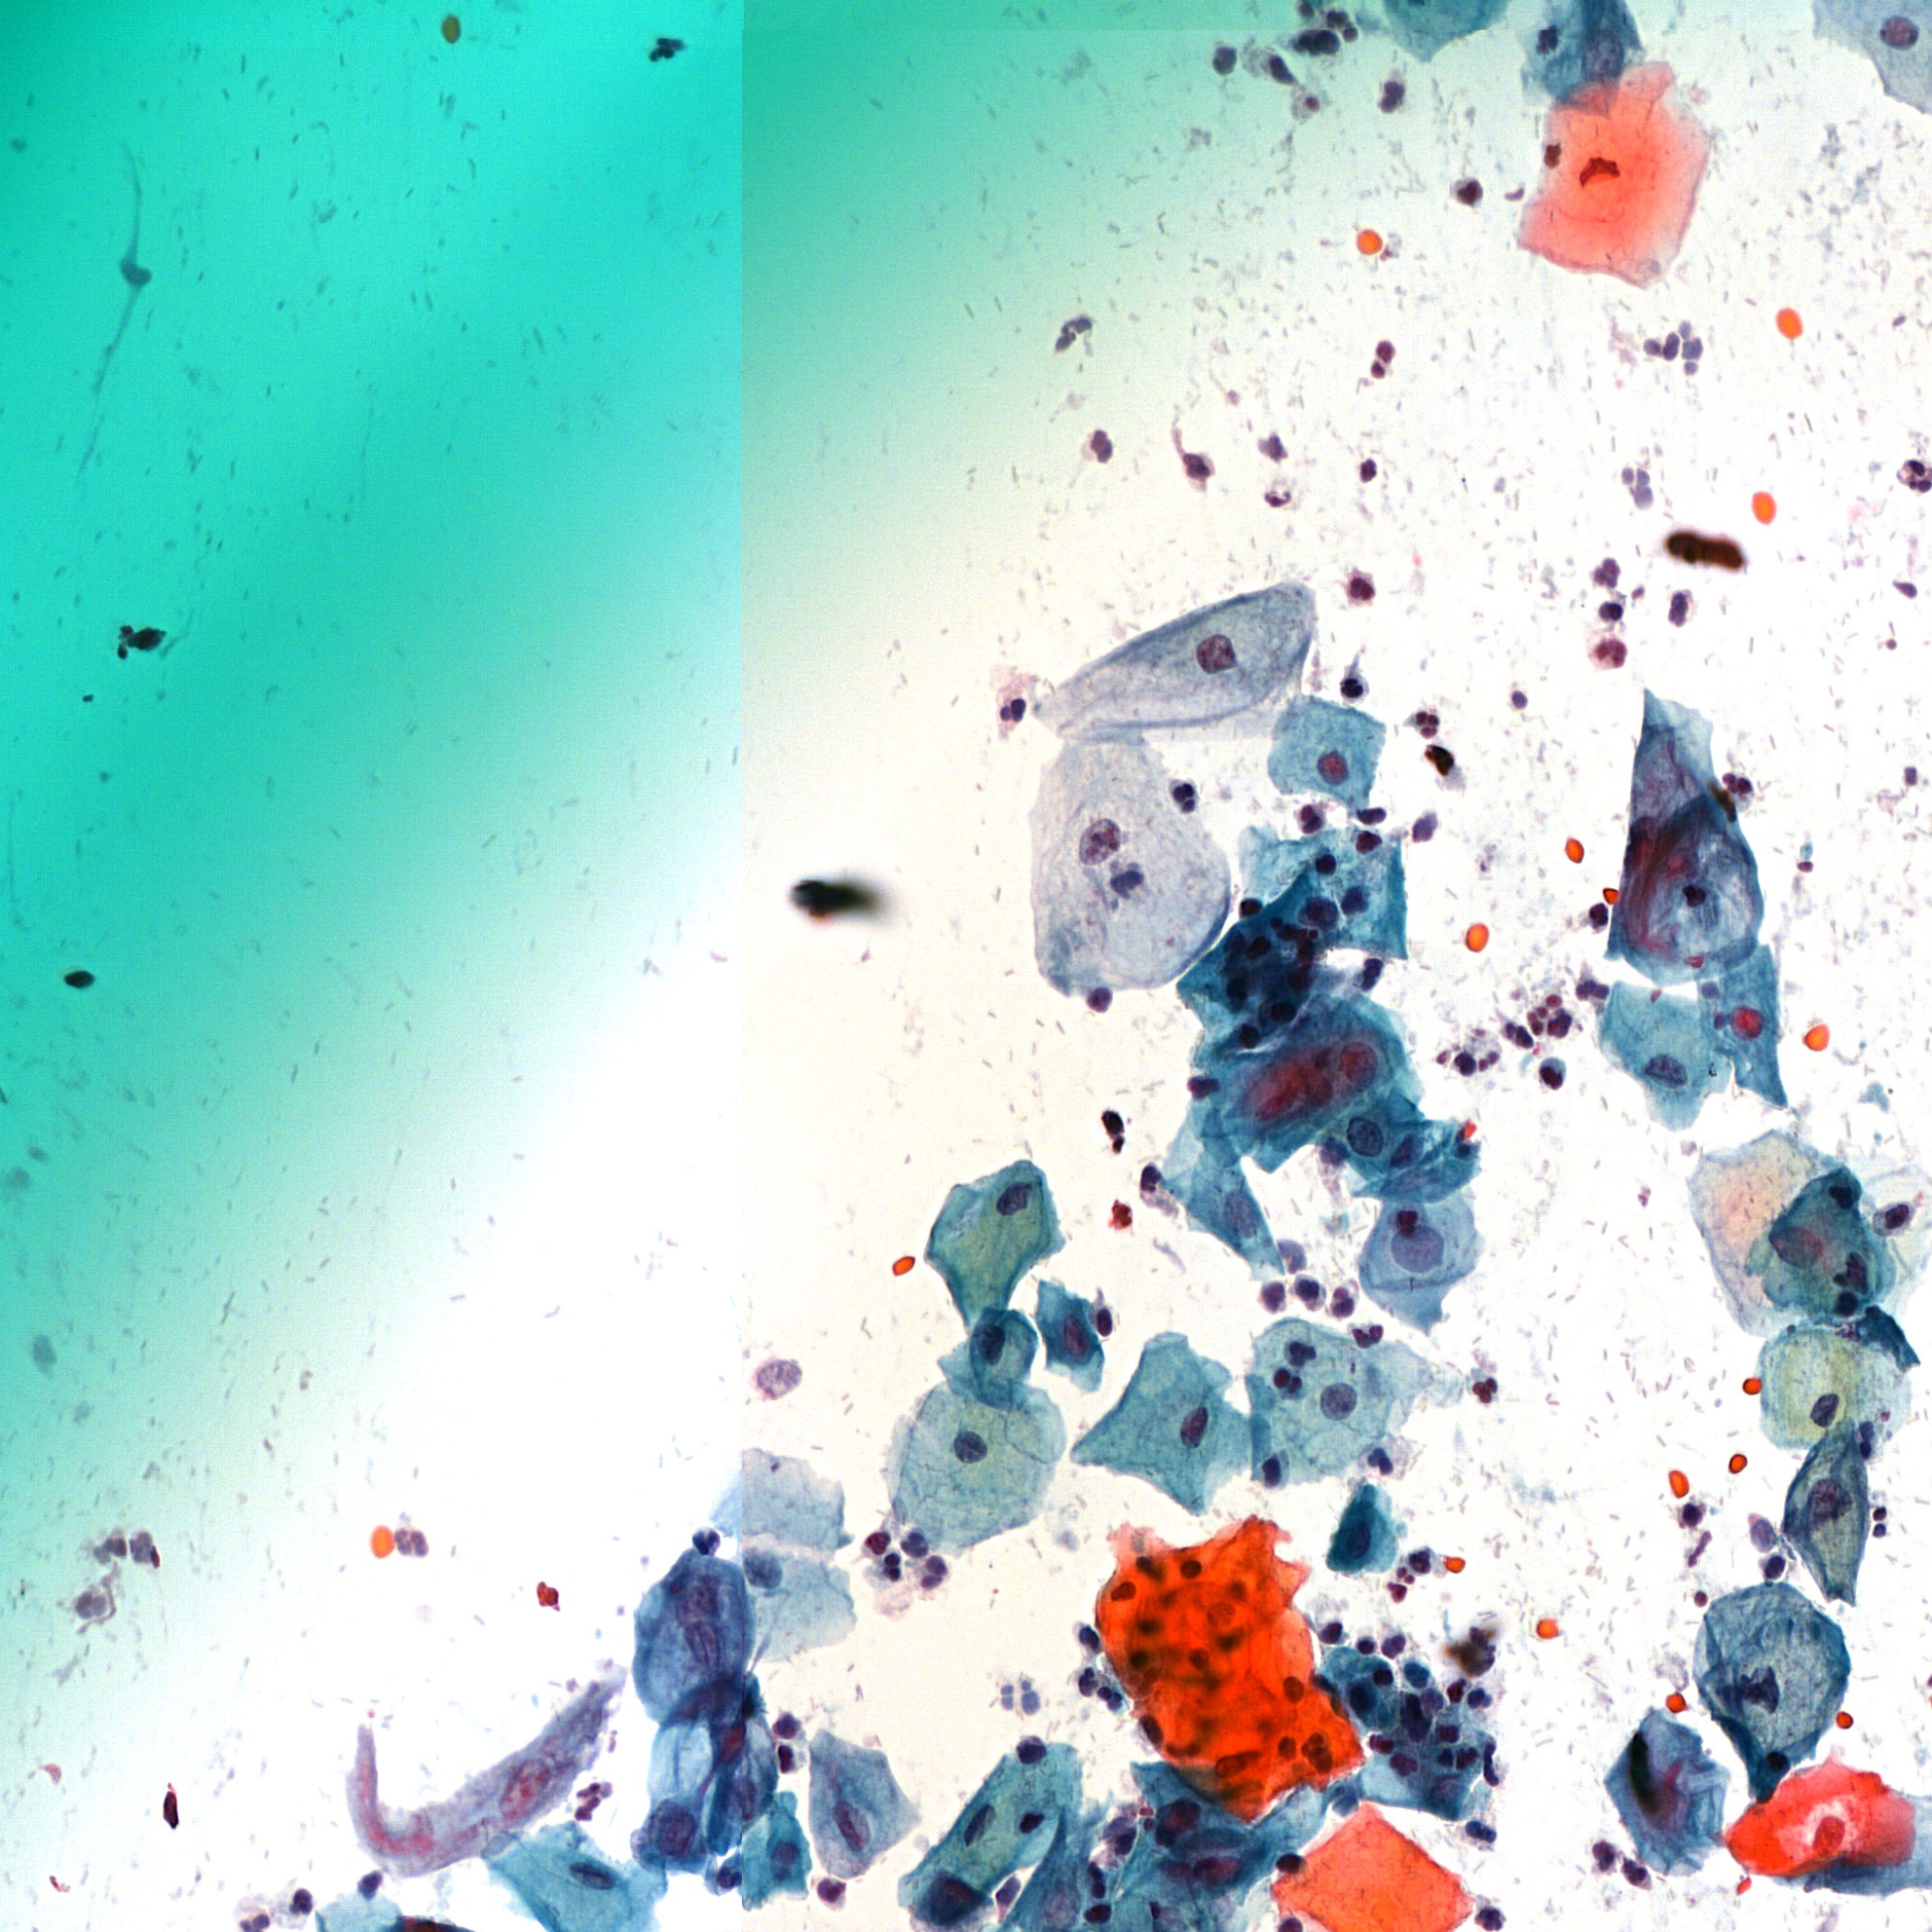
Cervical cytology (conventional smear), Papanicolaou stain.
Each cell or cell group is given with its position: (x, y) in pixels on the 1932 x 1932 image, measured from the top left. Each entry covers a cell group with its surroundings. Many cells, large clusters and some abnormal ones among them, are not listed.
Normal cells (NILM) at (1198, 663)
Normal cells (NILM) at (1325, 752)
Normal cells (NILM) at (1130, 876)
Normal cells (NILM) at (1690, 912)
Normal cells (NILM) at (1264, 1410)
Epithelial cell abnormality at (1766, 1679)
Normal cells (NILM) at (1430, 1750)